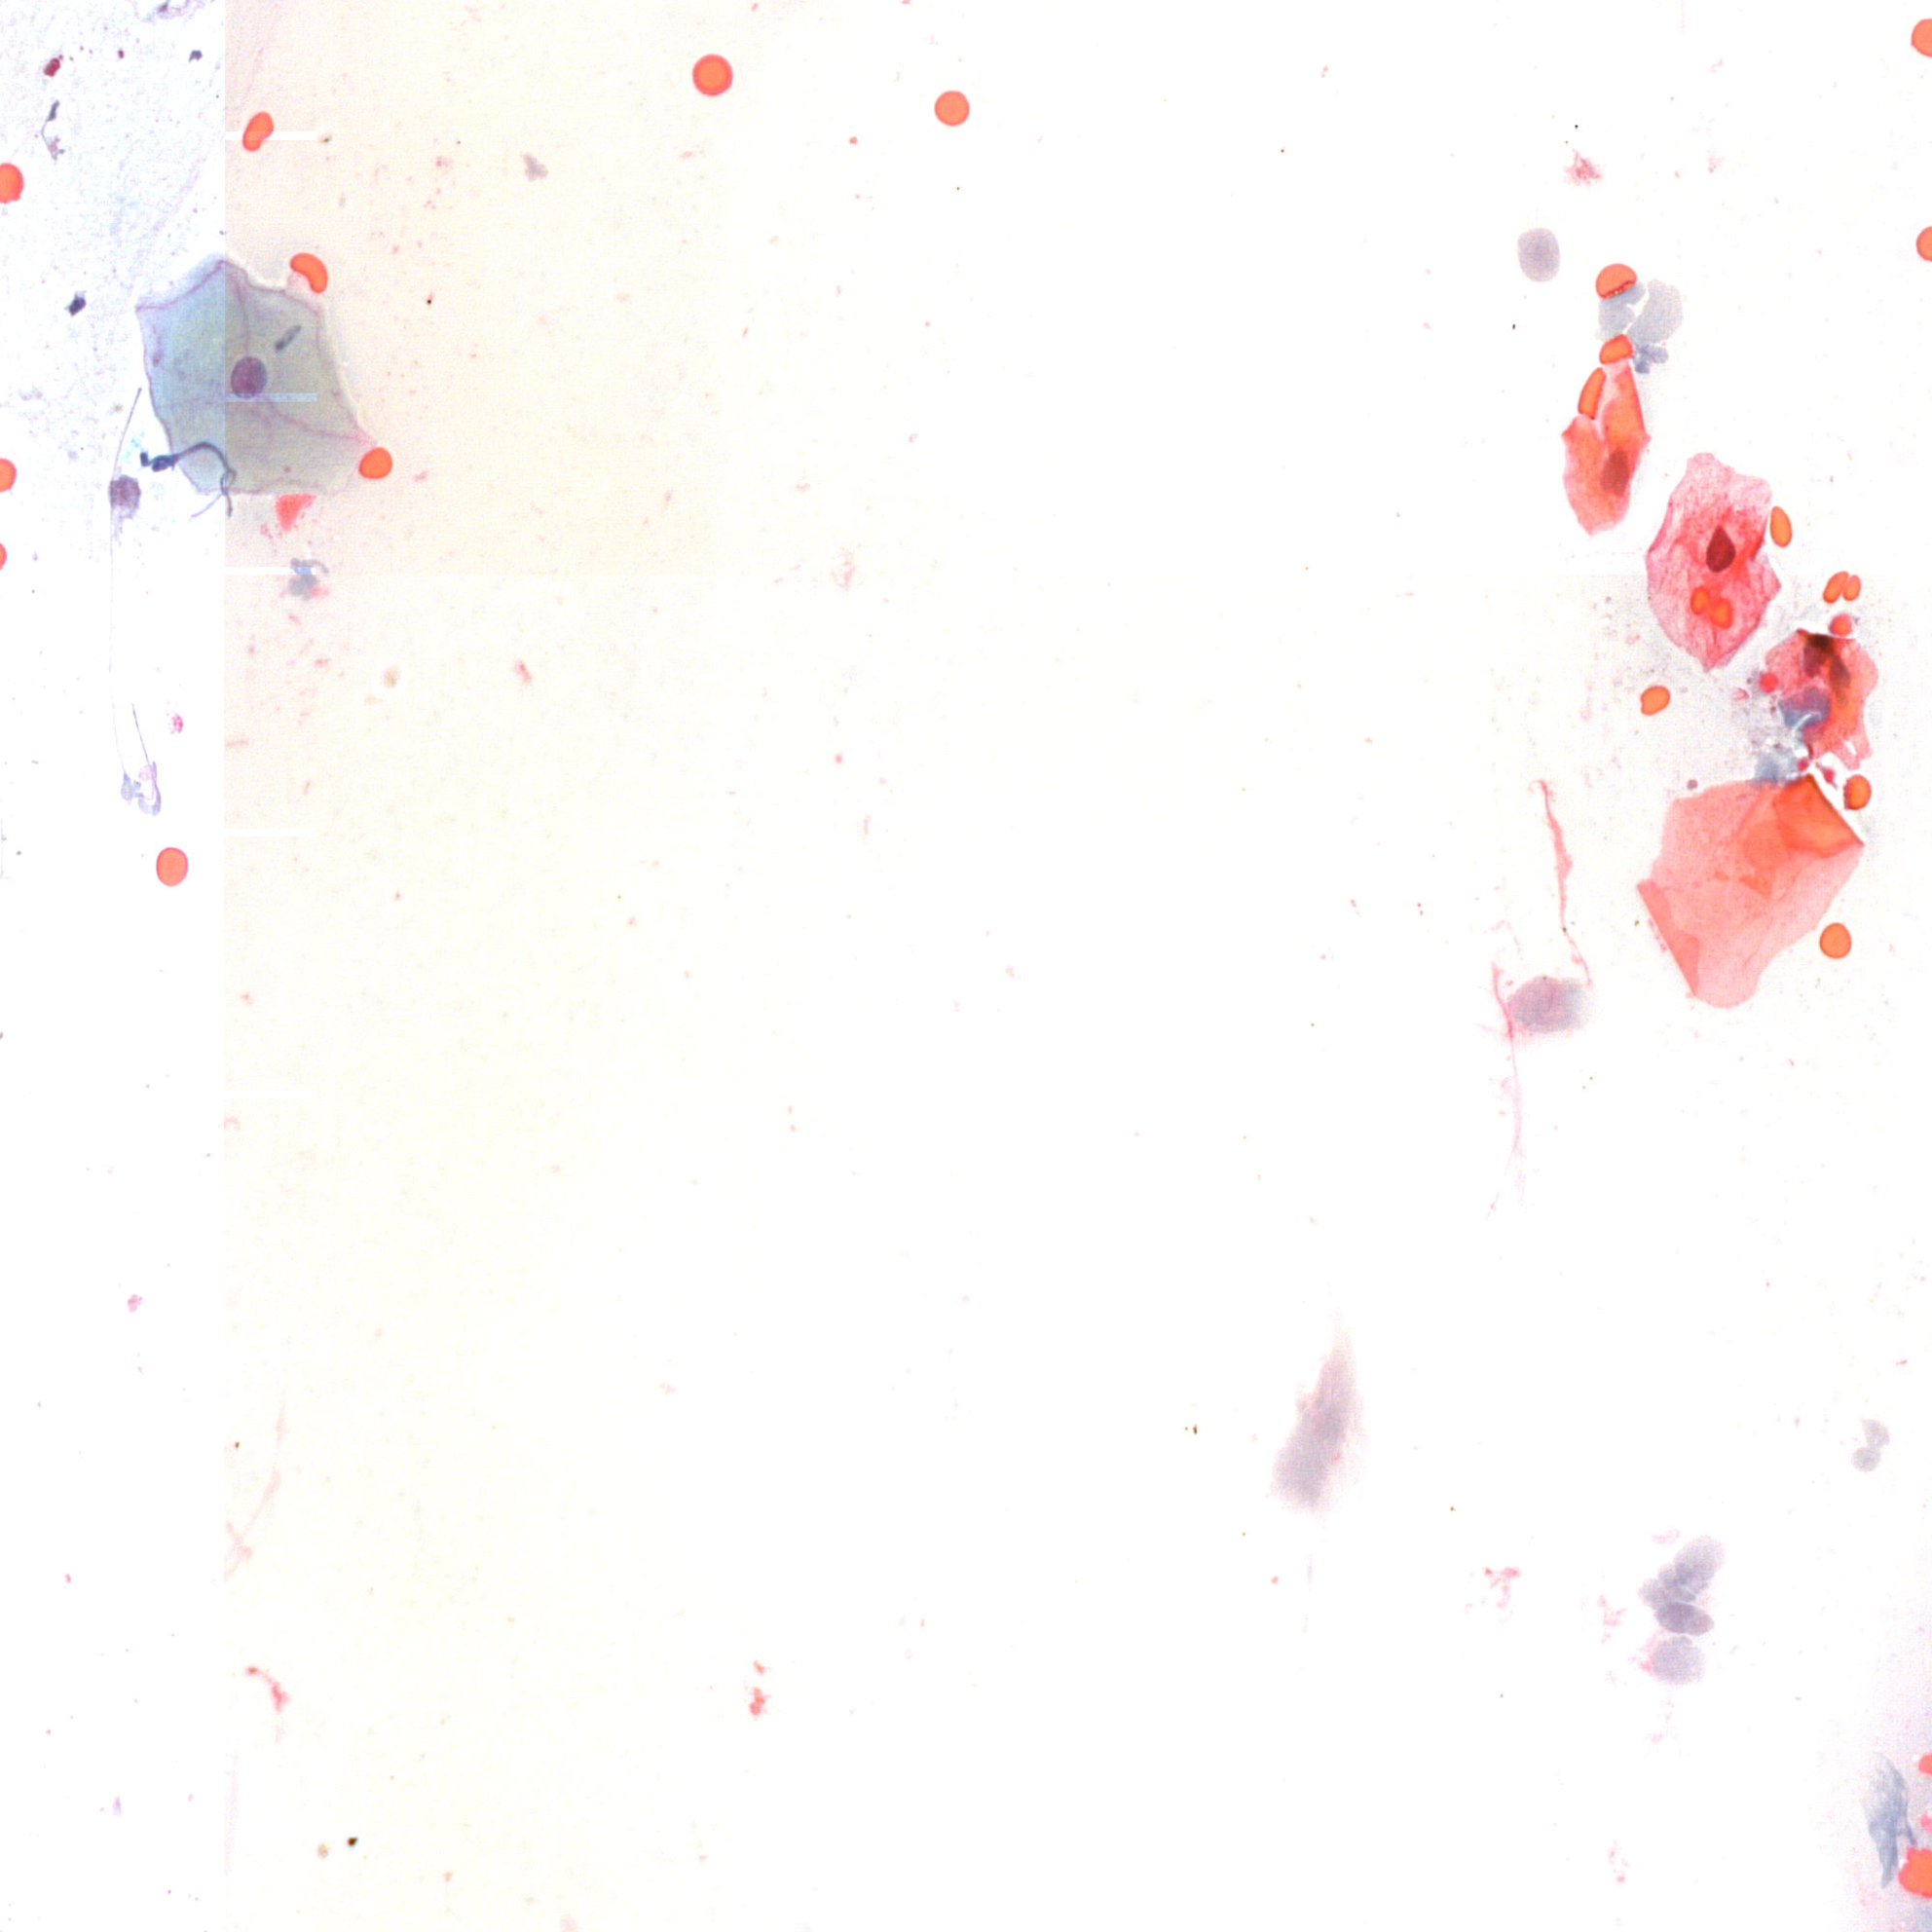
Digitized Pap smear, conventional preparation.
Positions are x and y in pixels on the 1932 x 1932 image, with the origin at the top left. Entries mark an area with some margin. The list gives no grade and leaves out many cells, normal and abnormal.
- x=202, y=373: normal, NILM
- x=1612, y=431: abnormal cells (epithelial cell abnormality)
- x=1717, y=558: normal, NILM
- x=1847, y=679: normal, NILM